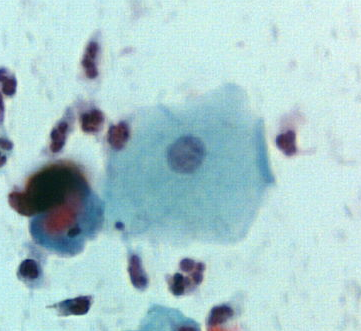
Digitized Pap smear, conventional preparation.
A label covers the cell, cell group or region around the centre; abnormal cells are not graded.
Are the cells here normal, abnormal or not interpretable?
Interpretation: normal, NILM.